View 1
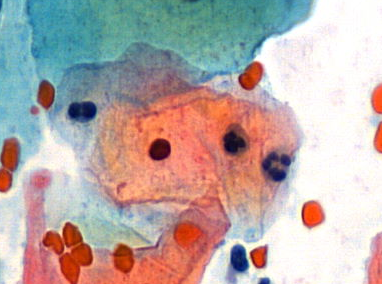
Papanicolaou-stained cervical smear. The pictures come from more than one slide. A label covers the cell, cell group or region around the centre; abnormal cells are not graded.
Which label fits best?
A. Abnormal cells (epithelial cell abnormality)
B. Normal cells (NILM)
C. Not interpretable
B. Normal cells (NILM)
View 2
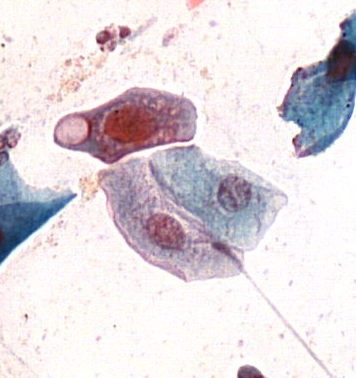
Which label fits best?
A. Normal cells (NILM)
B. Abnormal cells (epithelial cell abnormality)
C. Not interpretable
B. Abnormal cells (epithelial cell abnormality)
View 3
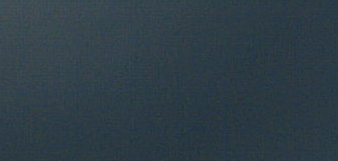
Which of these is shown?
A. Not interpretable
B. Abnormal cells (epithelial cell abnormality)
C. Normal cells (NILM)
A. Not interpretable